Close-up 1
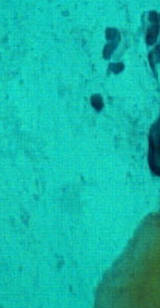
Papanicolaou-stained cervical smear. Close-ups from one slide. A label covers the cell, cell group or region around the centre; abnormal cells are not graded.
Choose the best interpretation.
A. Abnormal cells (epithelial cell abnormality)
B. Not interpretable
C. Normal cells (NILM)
B. Not interpretable
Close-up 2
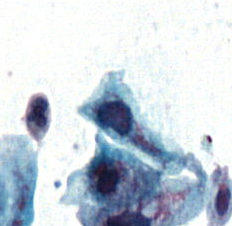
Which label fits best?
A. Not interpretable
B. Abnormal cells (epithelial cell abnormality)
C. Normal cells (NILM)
B. Abnormal cells (epithelial cell abnormality)